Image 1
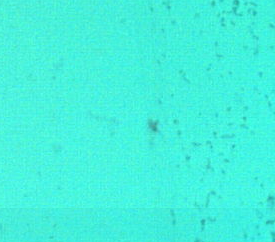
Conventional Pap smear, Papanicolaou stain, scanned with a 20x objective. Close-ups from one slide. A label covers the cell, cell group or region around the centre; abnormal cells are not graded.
Classified as not interpretable.
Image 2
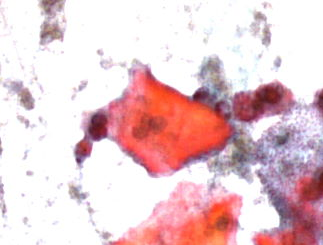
Classified as normal cells (NILM).
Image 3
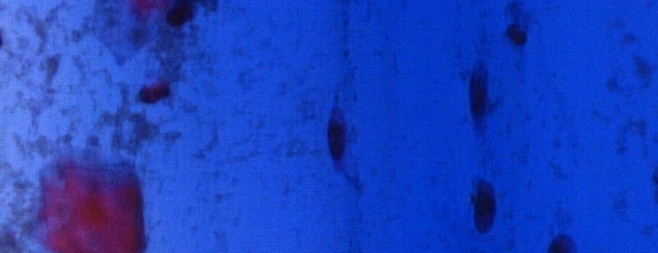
Seen here: not interpretable.
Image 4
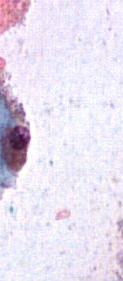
Read as not interpretable.
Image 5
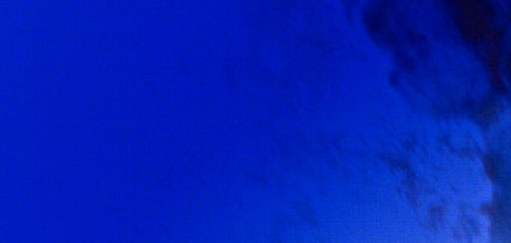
Read as not interpretable.